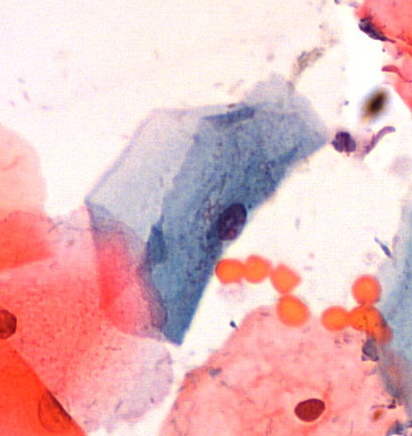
Conventional Pap smear, Papanicolaou stain, scanned with a 20x objective.
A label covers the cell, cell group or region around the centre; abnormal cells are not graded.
{"screening_result": "normal cells (NILM)"}